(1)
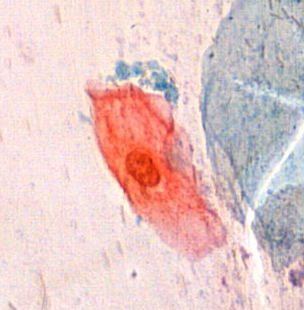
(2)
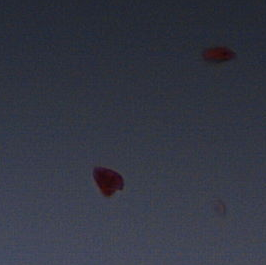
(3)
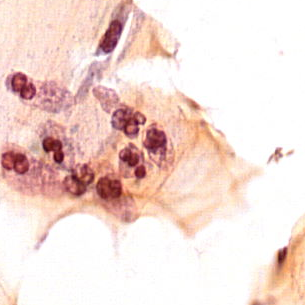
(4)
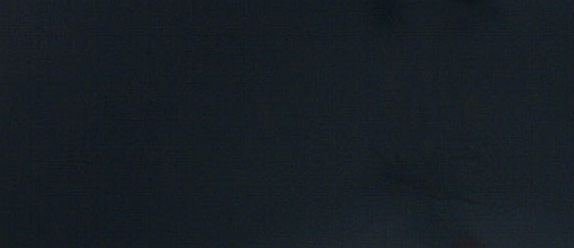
Conventional Pap smear, Papanicolaou stain, scanned with a 20x objective.
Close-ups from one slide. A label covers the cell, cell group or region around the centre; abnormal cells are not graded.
Image 1: normal, NILM
Image 2: not suitable for evaluation
Image 3: abnormal cells (epithelial cell abnormality)
Image 4: not suitable for evaluation